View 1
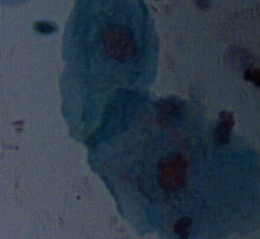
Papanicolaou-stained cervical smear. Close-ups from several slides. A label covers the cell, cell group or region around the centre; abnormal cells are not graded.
Screening result: no epithelial abnormality (NILM)
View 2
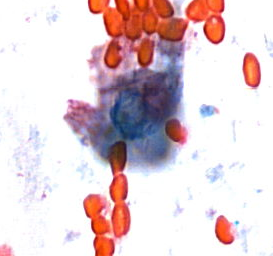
Screening result: abnormal epithelial cells
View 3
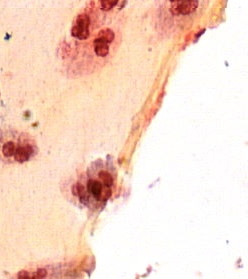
Screening result: abnormal epithelial cells
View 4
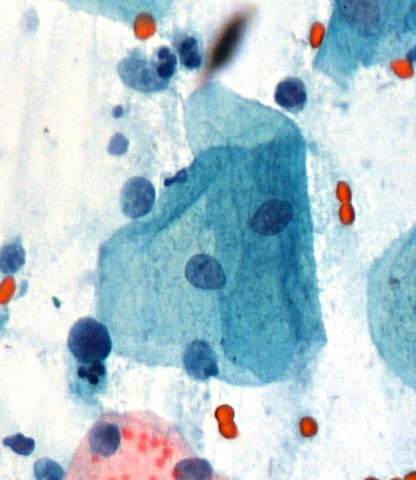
Screening result: no epithelial abnormality (NILM)
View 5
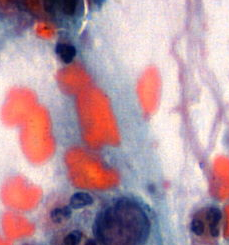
Screening result: abnormal epithelial cells